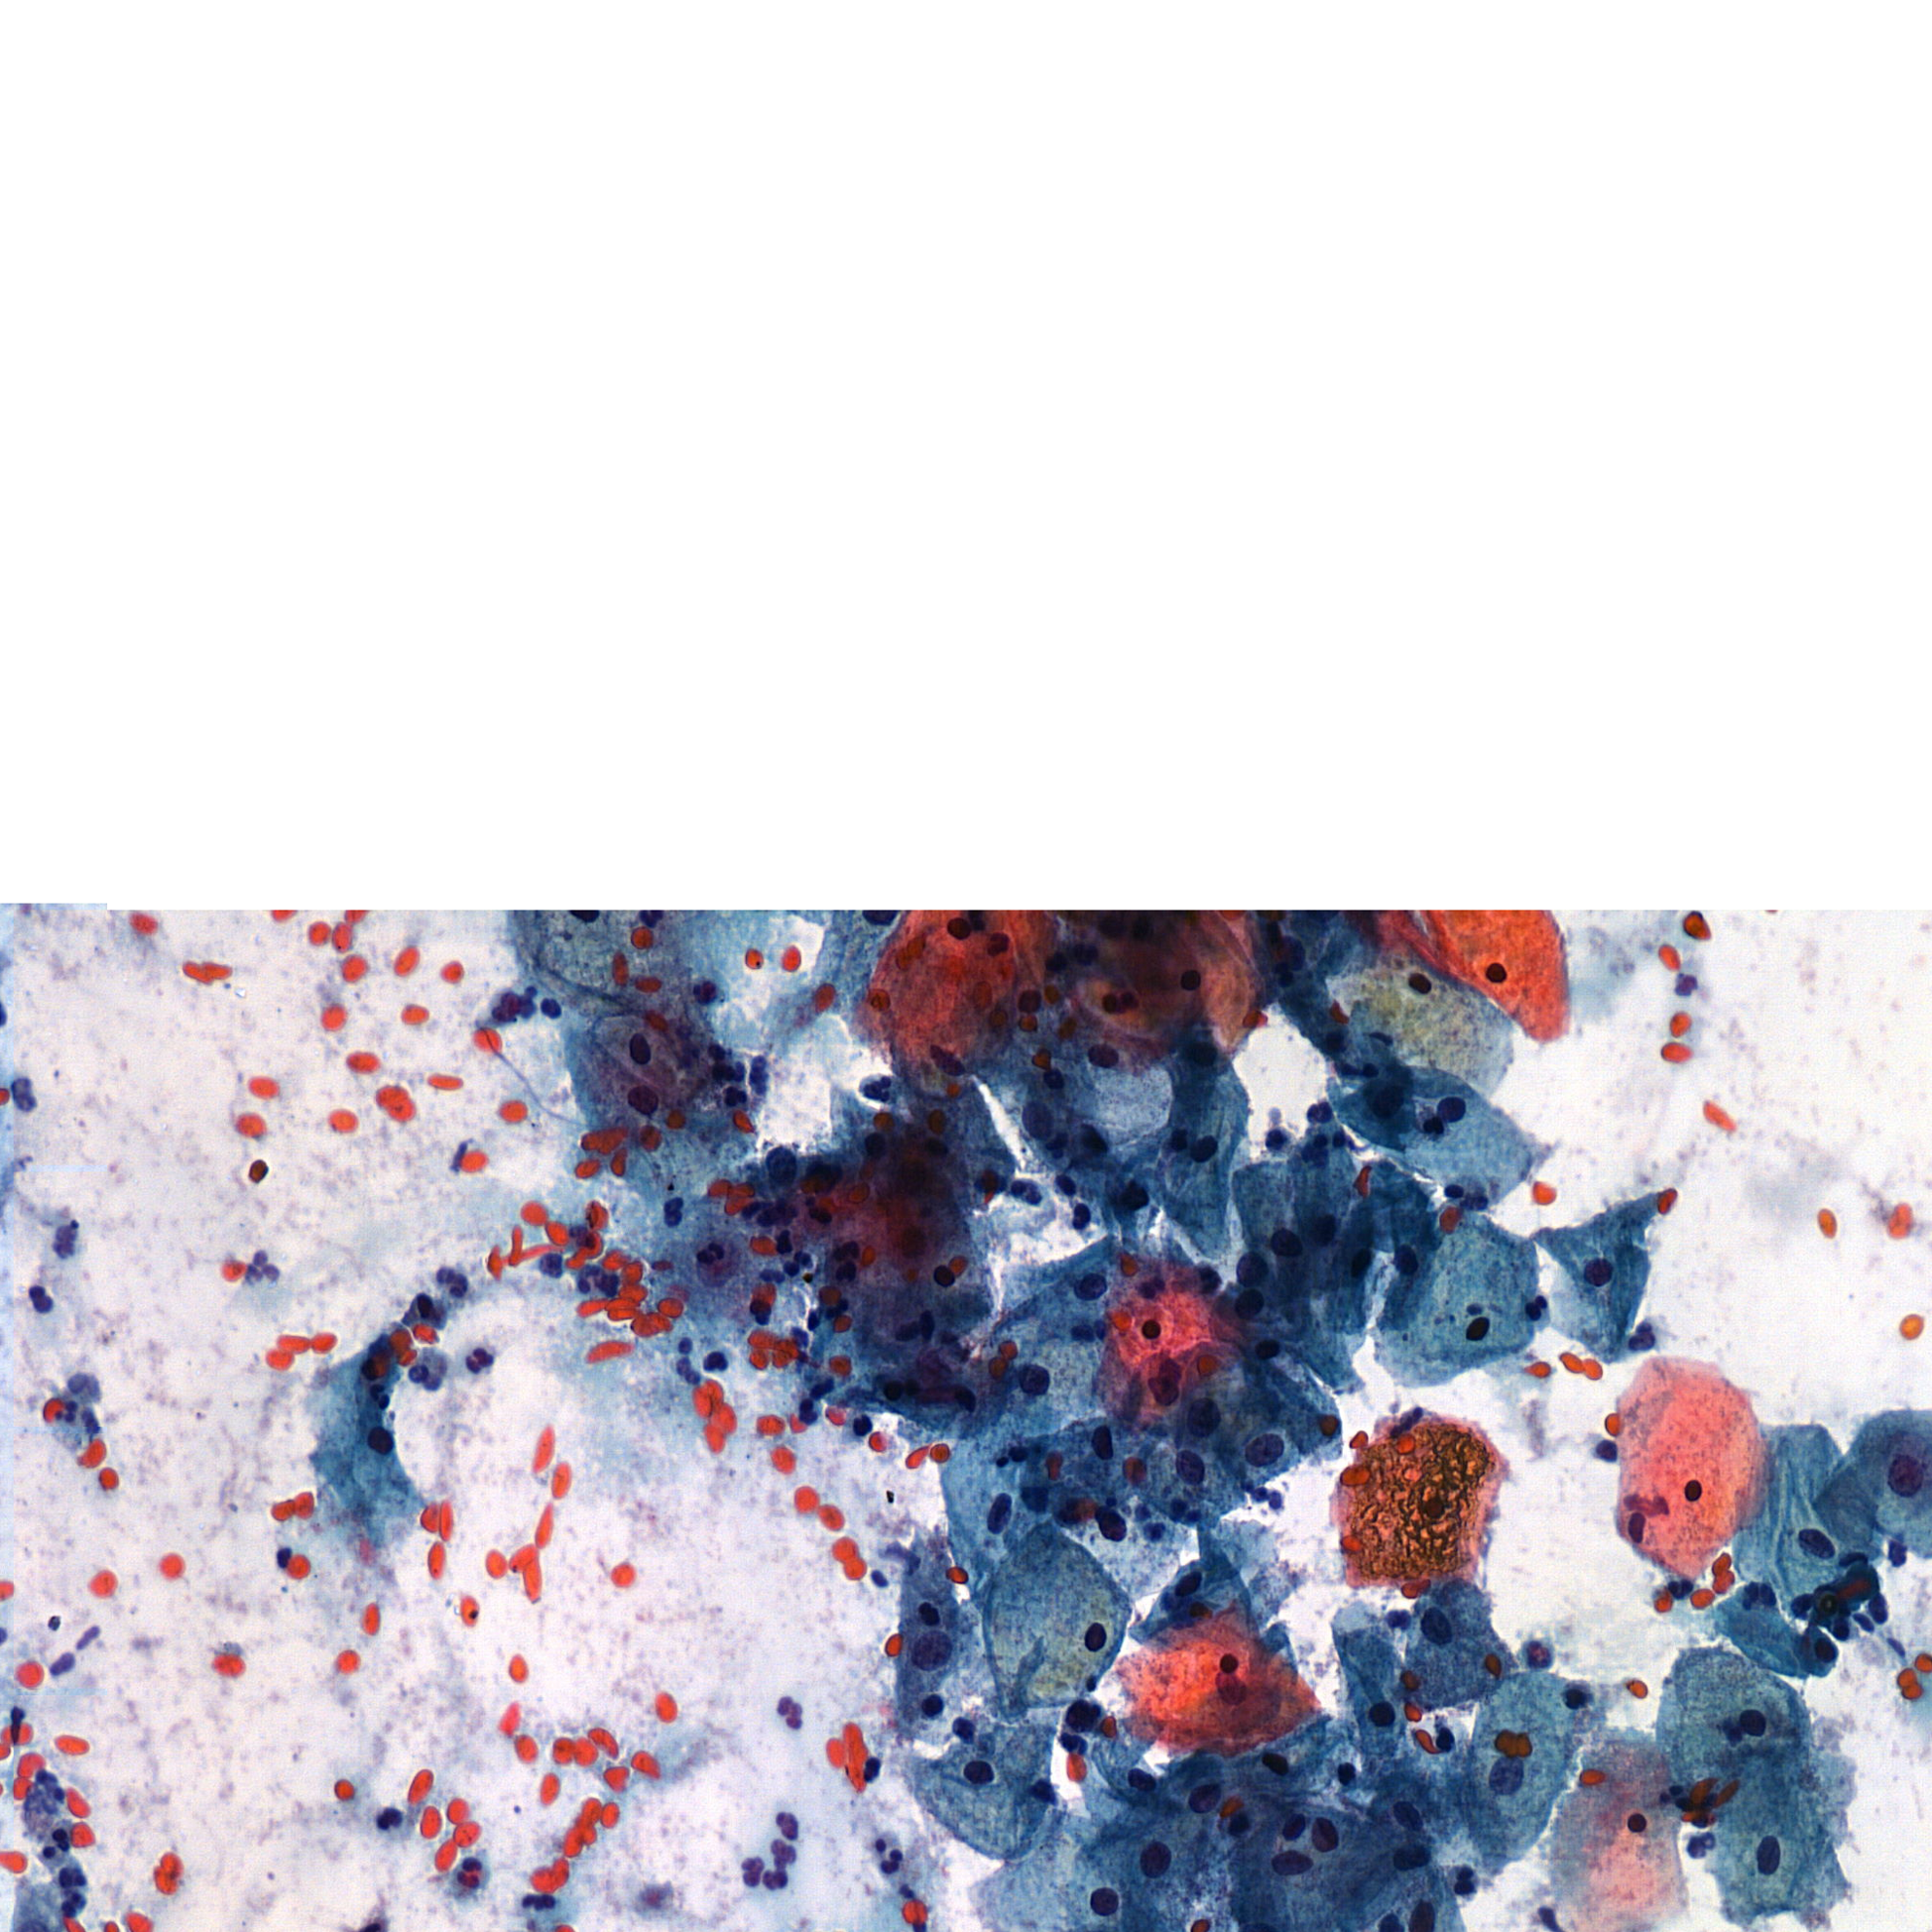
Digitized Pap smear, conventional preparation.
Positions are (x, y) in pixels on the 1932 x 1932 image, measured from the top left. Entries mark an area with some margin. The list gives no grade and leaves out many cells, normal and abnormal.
1. Normal, NILM: (361, 1468)
2. Normal, NILM: (1872, 1483)
3. Normal, NILM: (1161, 1505)
4. Normal, NILM: (1264, 1904)
5. Normal, NILM: (1435, 1917)